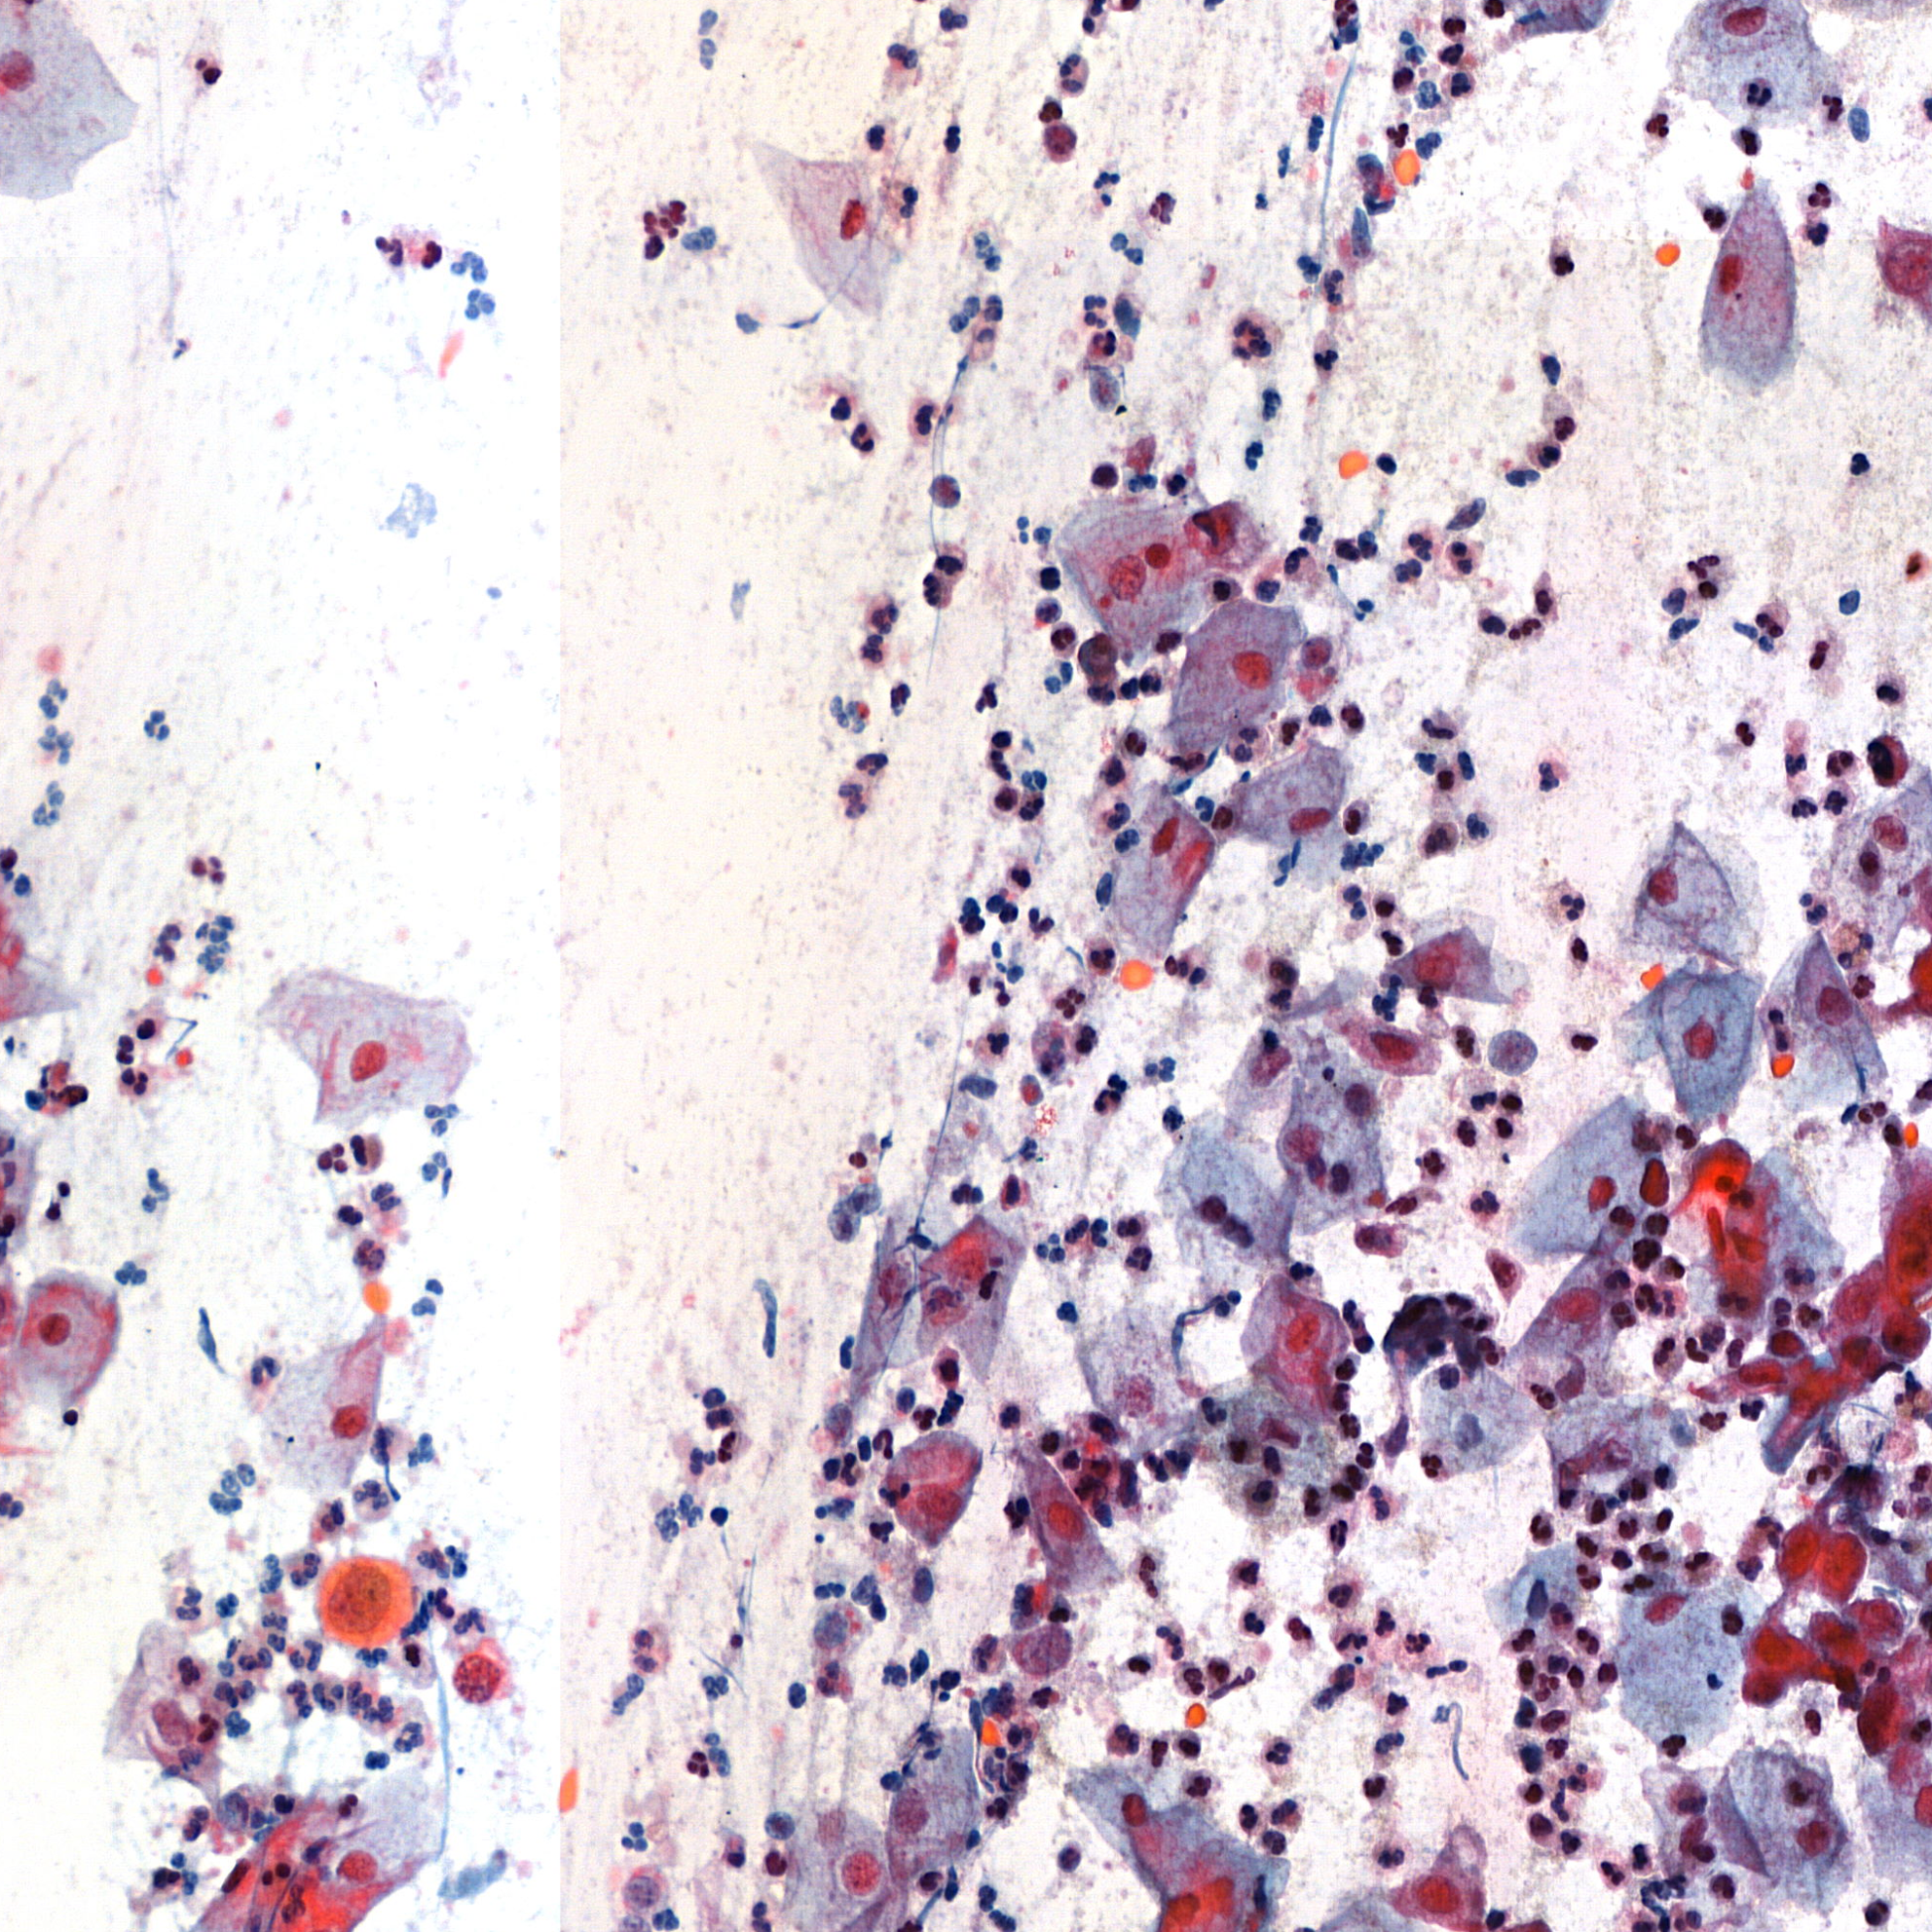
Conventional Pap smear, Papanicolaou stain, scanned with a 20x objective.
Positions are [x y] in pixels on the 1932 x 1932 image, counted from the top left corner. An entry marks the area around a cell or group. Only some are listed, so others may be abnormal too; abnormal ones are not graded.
Abnormal epithelial cells: [1744 17]; [1068 563]; [932 1310]; [911 1497]; [378 1616]; [181 1705]
Normal cells (NILM): [888 153]; [1604 1147]